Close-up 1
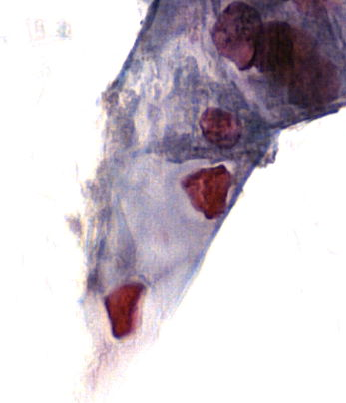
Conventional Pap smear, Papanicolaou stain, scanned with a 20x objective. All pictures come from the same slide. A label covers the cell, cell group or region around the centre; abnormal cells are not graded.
{"screening_result": "abnormal cells (epithelial cell abnormality)"}
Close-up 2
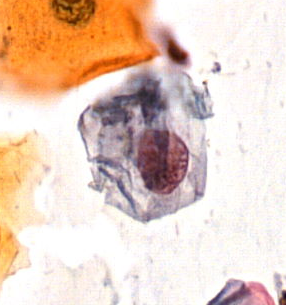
{"screening_result": "abnormal cells (epithelial cell abnormality)"}
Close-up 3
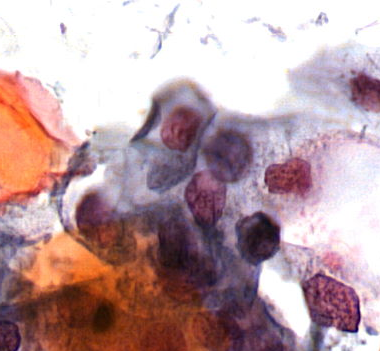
{"screening_result": "abnormal cells (epithelial cell abnormality)"}
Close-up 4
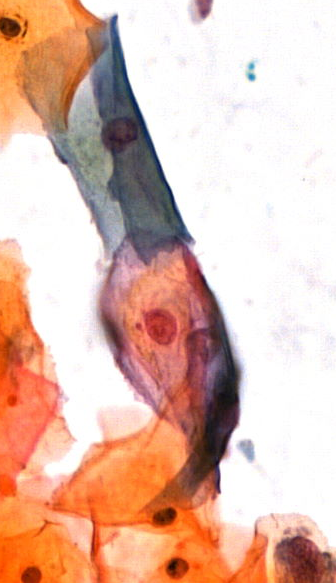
{"screening_result": "normal cells (NILM)"}
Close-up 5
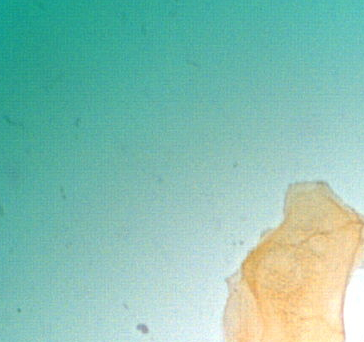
{"screening_result": "normal cells (NILM)"}